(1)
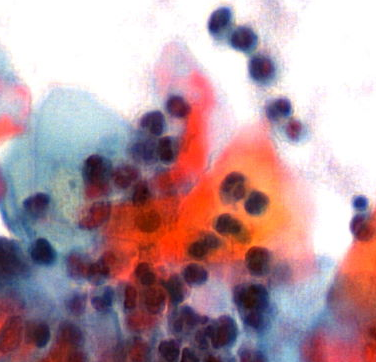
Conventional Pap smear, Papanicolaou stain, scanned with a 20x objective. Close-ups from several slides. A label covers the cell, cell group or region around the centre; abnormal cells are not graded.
Seen here: no epithelial abnormality (NILM).
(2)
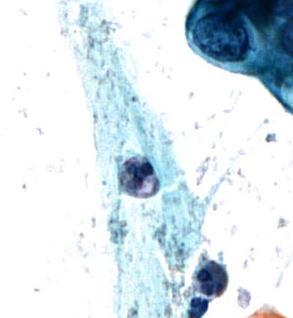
Classified as abnormal cells (epithelial cell abnormality).
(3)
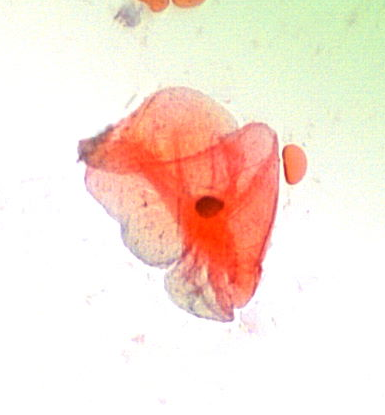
Interpretation: no epithelial abnormality (NILM).
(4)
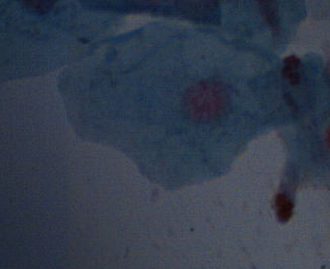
Classified as no epithelial abnormality (NILM).
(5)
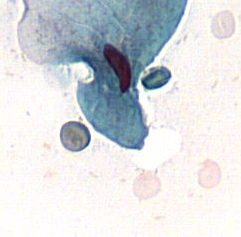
Classified as not suitable for evaluation.
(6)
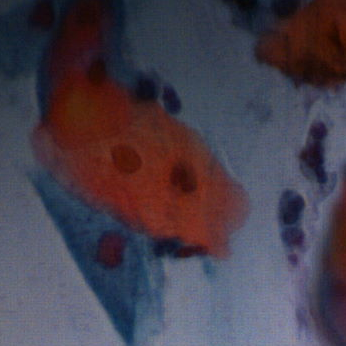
Interpretation: no epithelial abnormality (NILM).